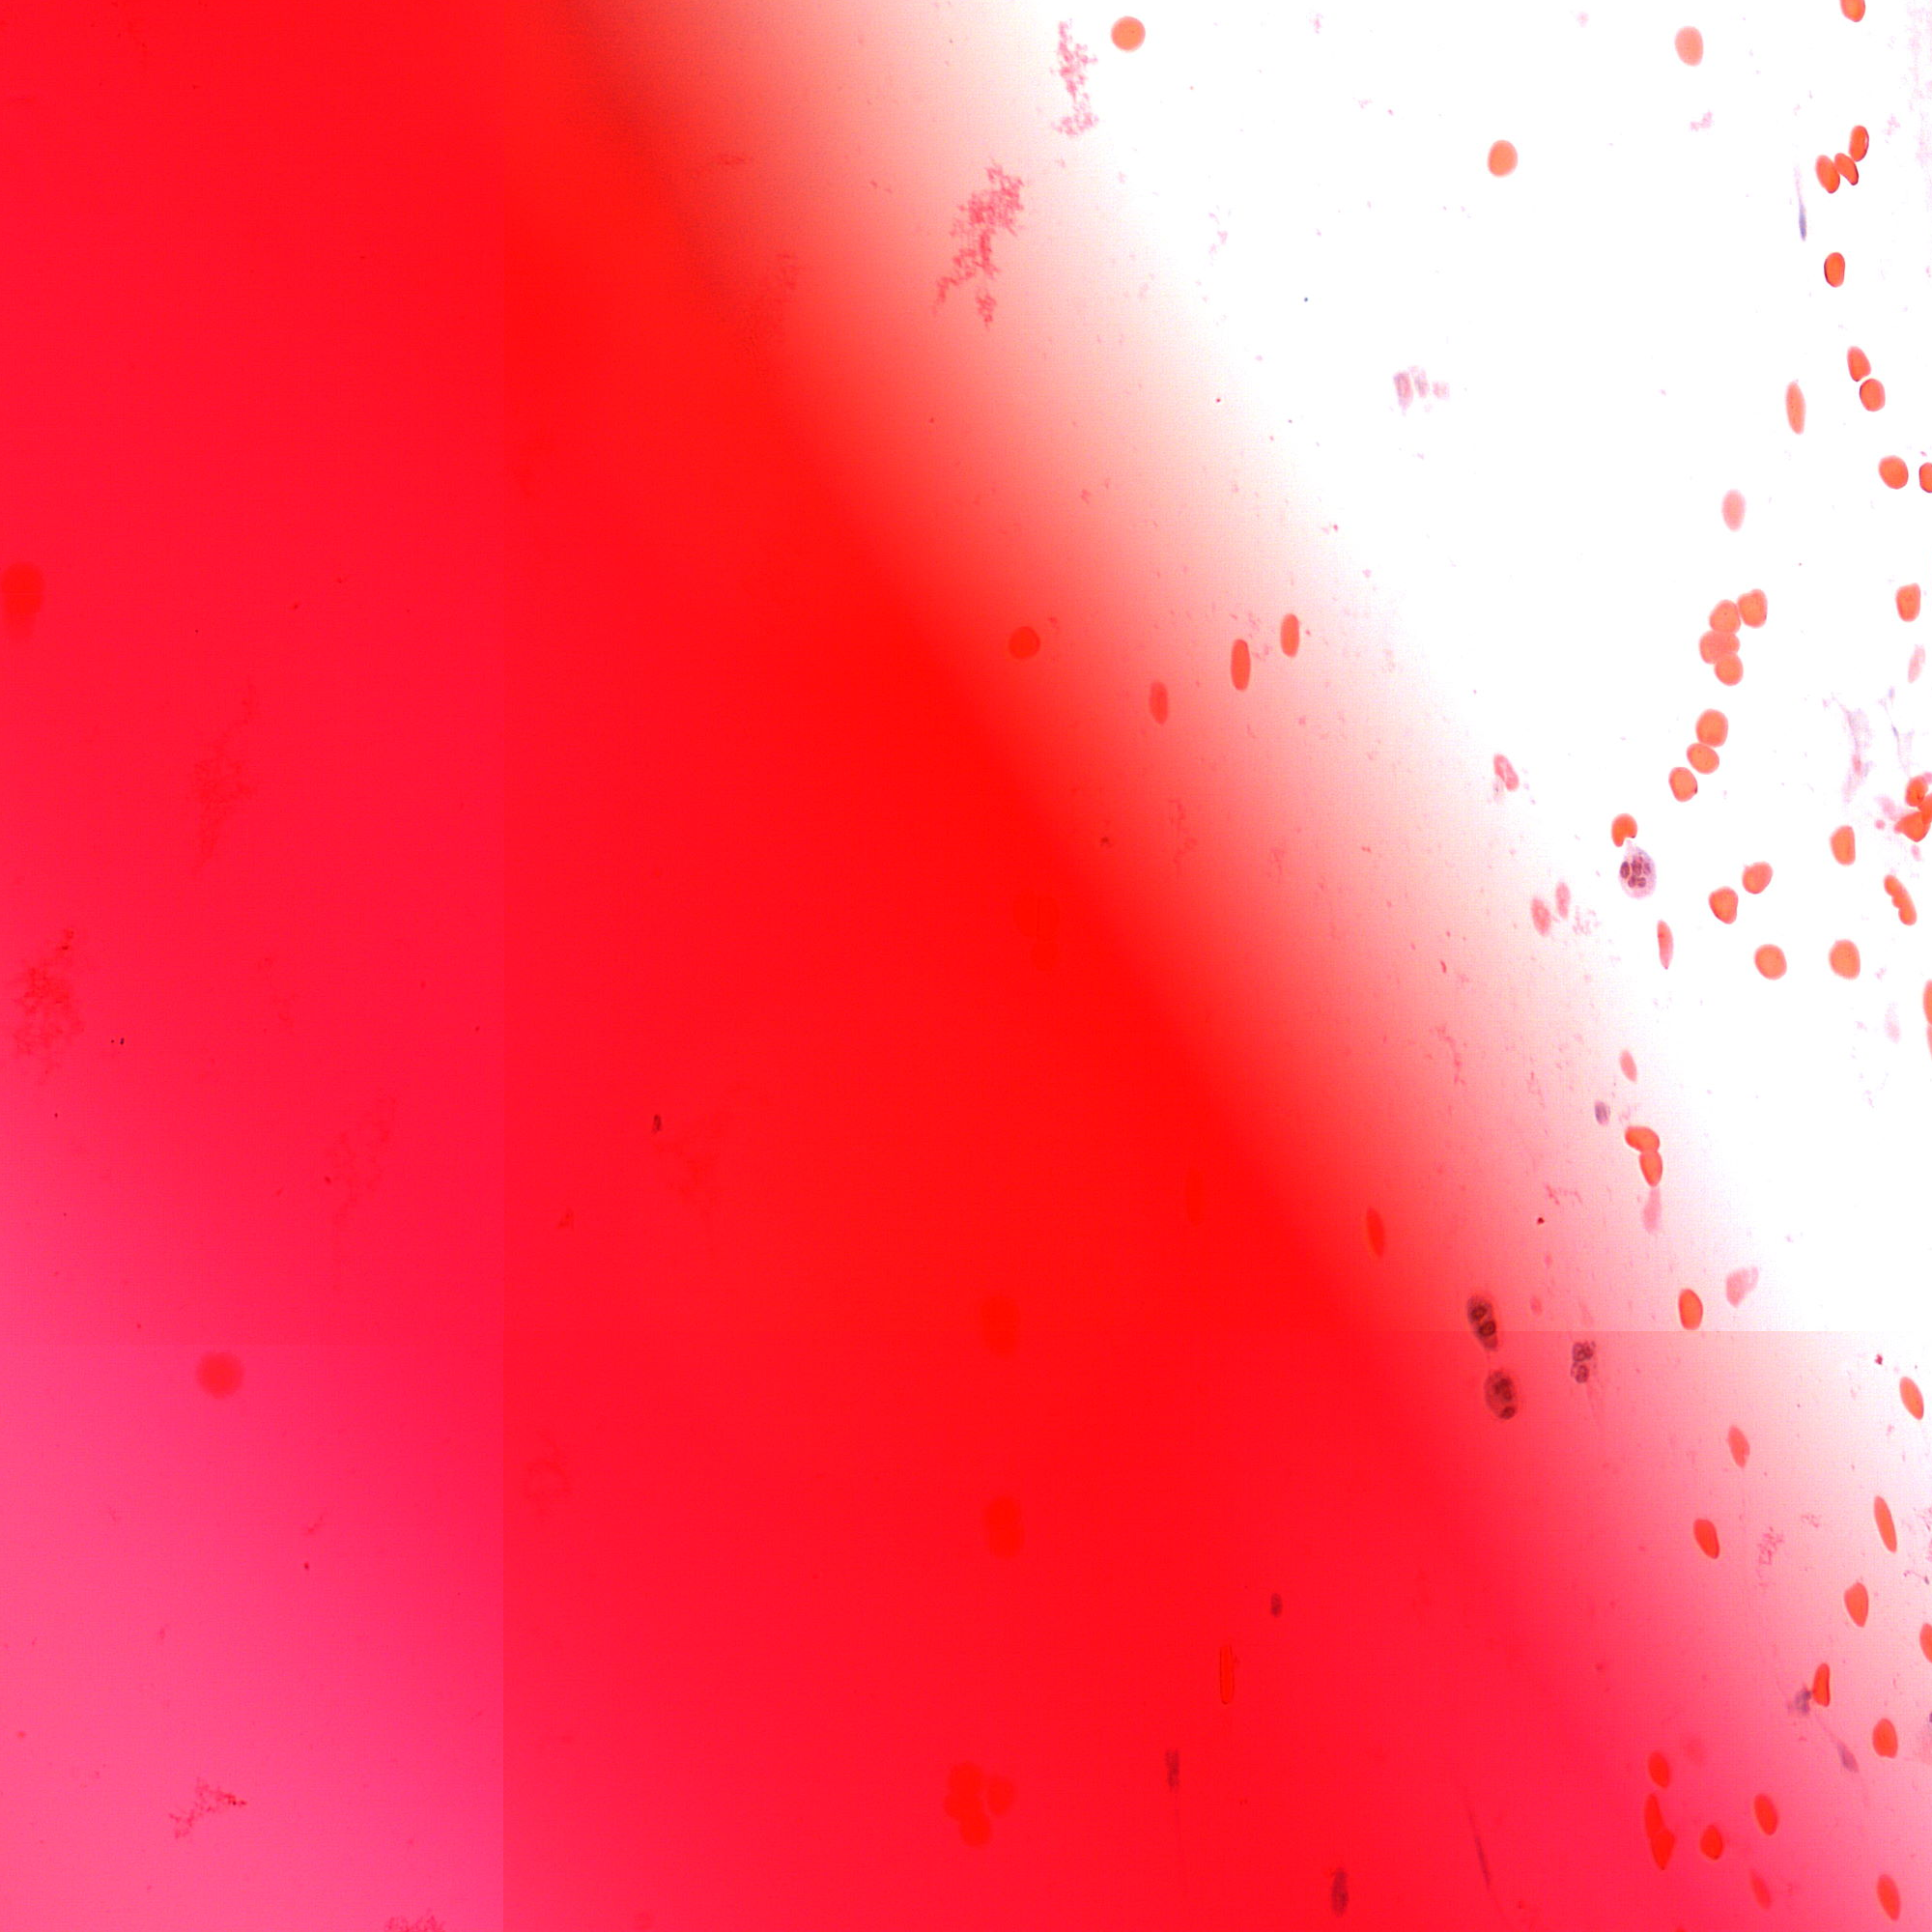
Conventional Pap smear, Papanicolaou stain, scanned with a 20x objective.
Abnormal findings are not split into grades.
Seen here: unsuitable for assessment.